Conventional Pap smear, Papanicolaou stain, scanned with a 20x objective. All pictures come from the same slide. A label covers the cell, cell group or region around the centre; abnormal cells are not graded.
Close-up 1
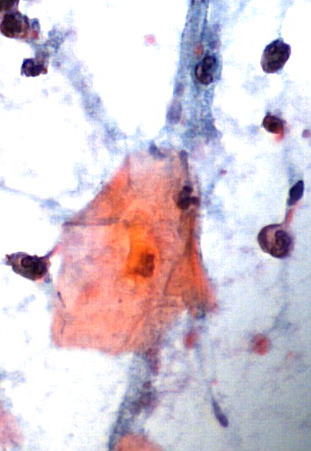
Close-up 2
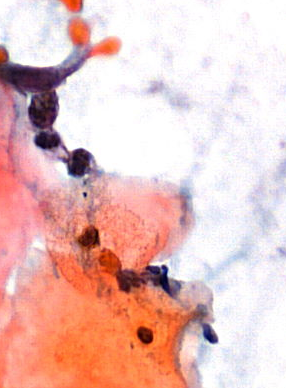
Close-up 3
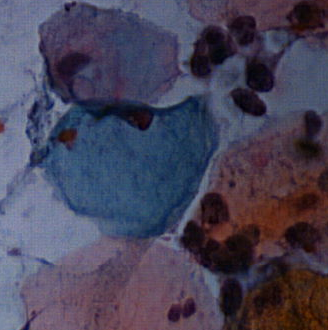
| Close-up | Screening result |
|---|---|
| 1 | normal, NILM |
| 2 | normal, NILM |
| 3 | normal, NILM |